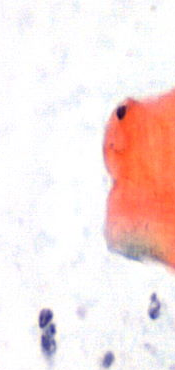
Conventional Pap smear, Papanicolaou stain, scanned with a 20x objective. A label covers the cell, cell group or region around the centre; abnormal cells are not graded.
{"screening_result": "not interpretable"}